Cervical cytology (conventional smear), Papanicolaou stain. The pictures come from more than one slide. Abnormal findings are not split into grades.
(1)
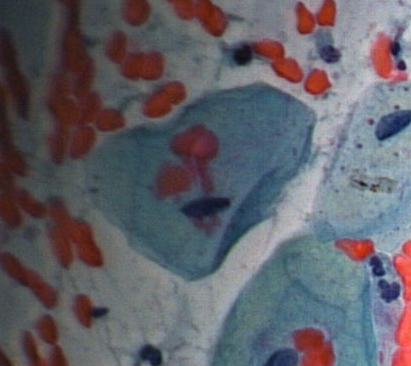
Interpretation: abnormal epithelial cells.
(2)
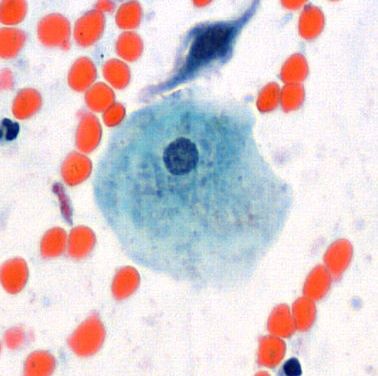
Read as no epithelial abnormality (NILM).
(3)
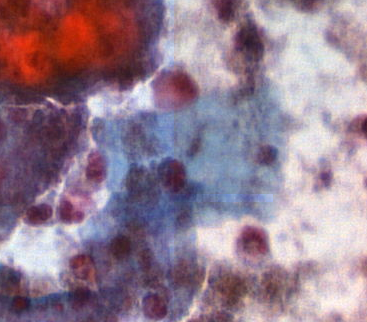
Classified as not interpretable.
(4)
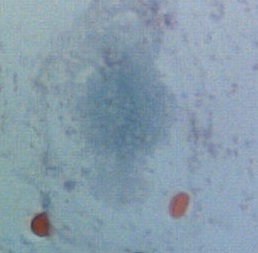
Classified as not interpretable.
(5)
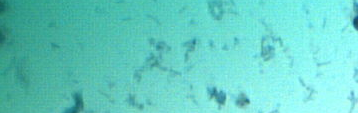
Not interpretable.
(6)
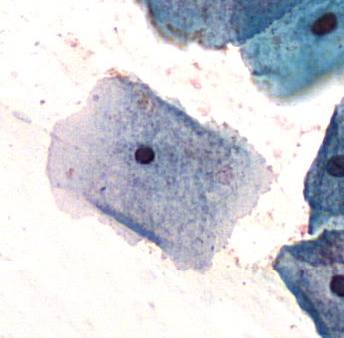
Interpretation: no epithelial abnormality (NILM).
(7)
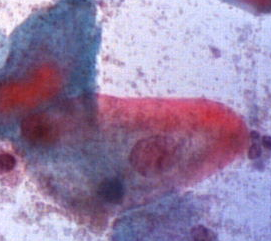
Read as abnormal epithelial cells.
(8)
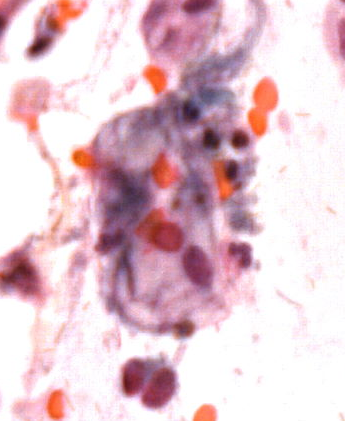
Seen here: not interpretable.